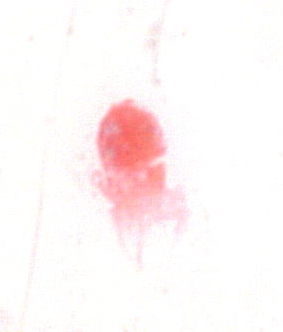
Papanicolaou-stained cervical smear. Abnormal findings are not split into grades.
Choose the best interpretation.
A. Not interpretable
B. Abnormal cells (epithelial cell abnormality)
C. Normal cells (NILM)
A. Not interpretable